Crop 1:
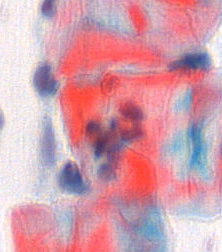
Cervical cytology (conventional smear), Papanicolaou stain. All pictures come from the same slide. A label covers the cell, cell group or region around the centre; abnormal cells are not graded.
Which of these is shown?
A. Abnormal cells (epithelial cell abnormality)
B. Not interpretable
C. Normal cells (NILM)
B. Not interpretable
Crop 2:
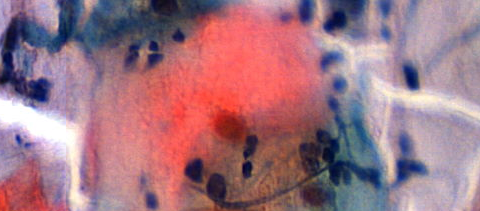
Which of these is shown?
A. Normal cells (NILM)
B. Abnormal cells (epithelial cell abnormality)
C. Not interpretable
C. Not interpretable
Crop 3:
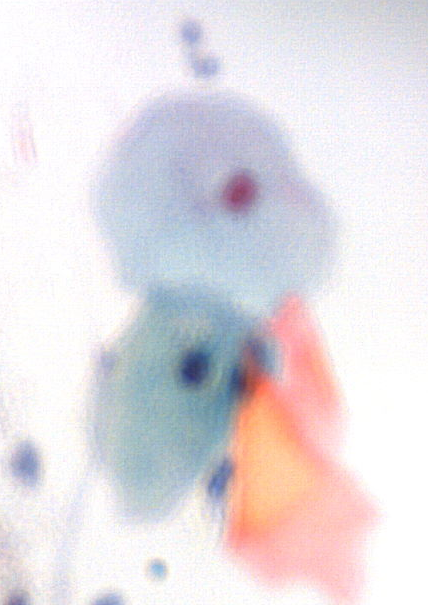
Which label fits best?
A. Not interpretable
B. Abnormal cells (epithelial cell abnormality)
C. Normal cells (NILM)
A. Not interpretable